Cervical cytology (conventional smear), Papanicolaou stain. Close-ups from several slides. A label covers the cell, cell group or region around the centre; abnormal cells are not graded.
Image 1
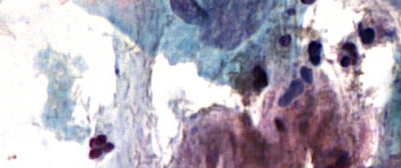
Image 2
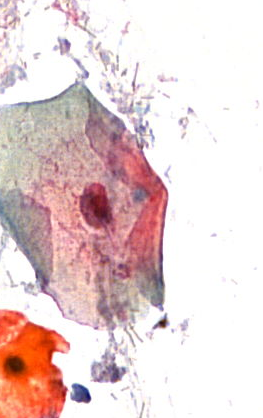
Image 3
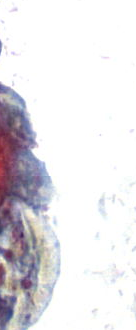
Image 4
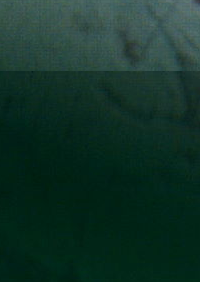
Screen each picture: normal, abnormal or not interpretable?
Image 1: not interpretable
Image 2: no epithelial abnormality (NILM)
Image 3: not interpretable
Image 4: not interpretable